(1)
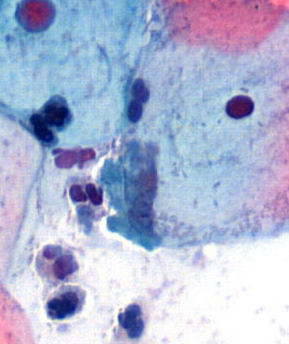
Digitized Pap smear, conventional preparation.
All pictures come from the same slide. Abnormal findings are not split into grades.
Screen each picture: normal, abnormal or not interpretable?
Read as no epithelial abnormality (NILM).
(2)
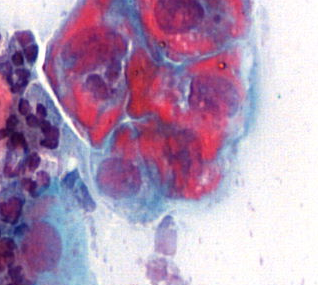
Classified as abnormal epithelial cells.
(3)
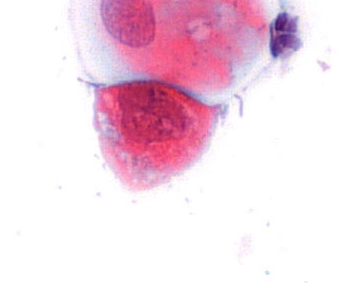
Read as abnormal epithelial cells.
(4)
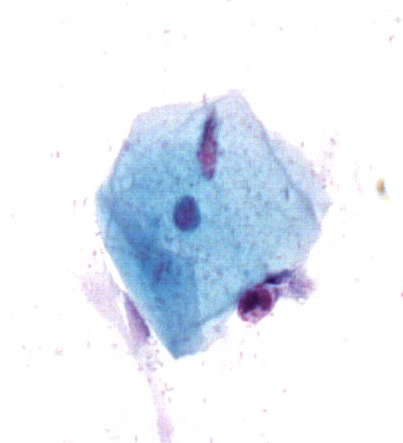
Interpretation: no epithelial abnormality (NILM).
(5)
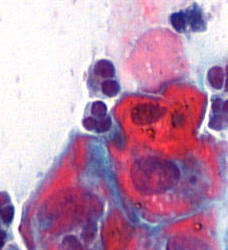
Interpretation: abnormal epithelial cells.
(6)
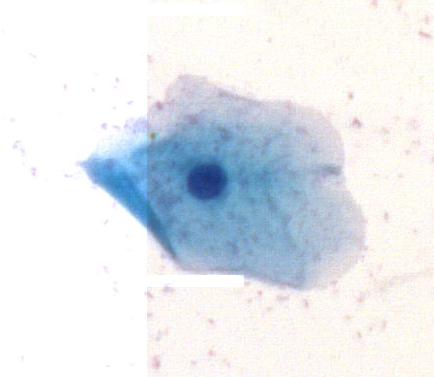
Interpretation: no epithelial abnormality (NILM).
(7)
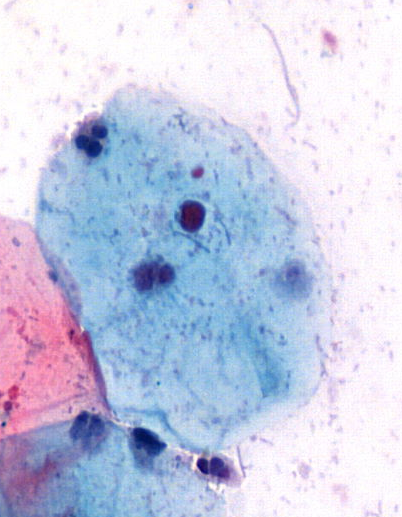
Interpretation: no epithelial abnormality (NILM).
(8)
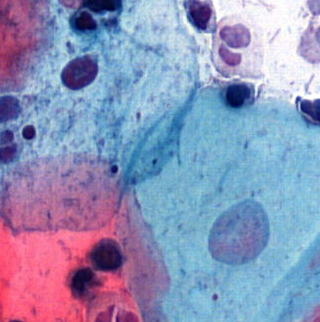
Abnormal epithelial cells.